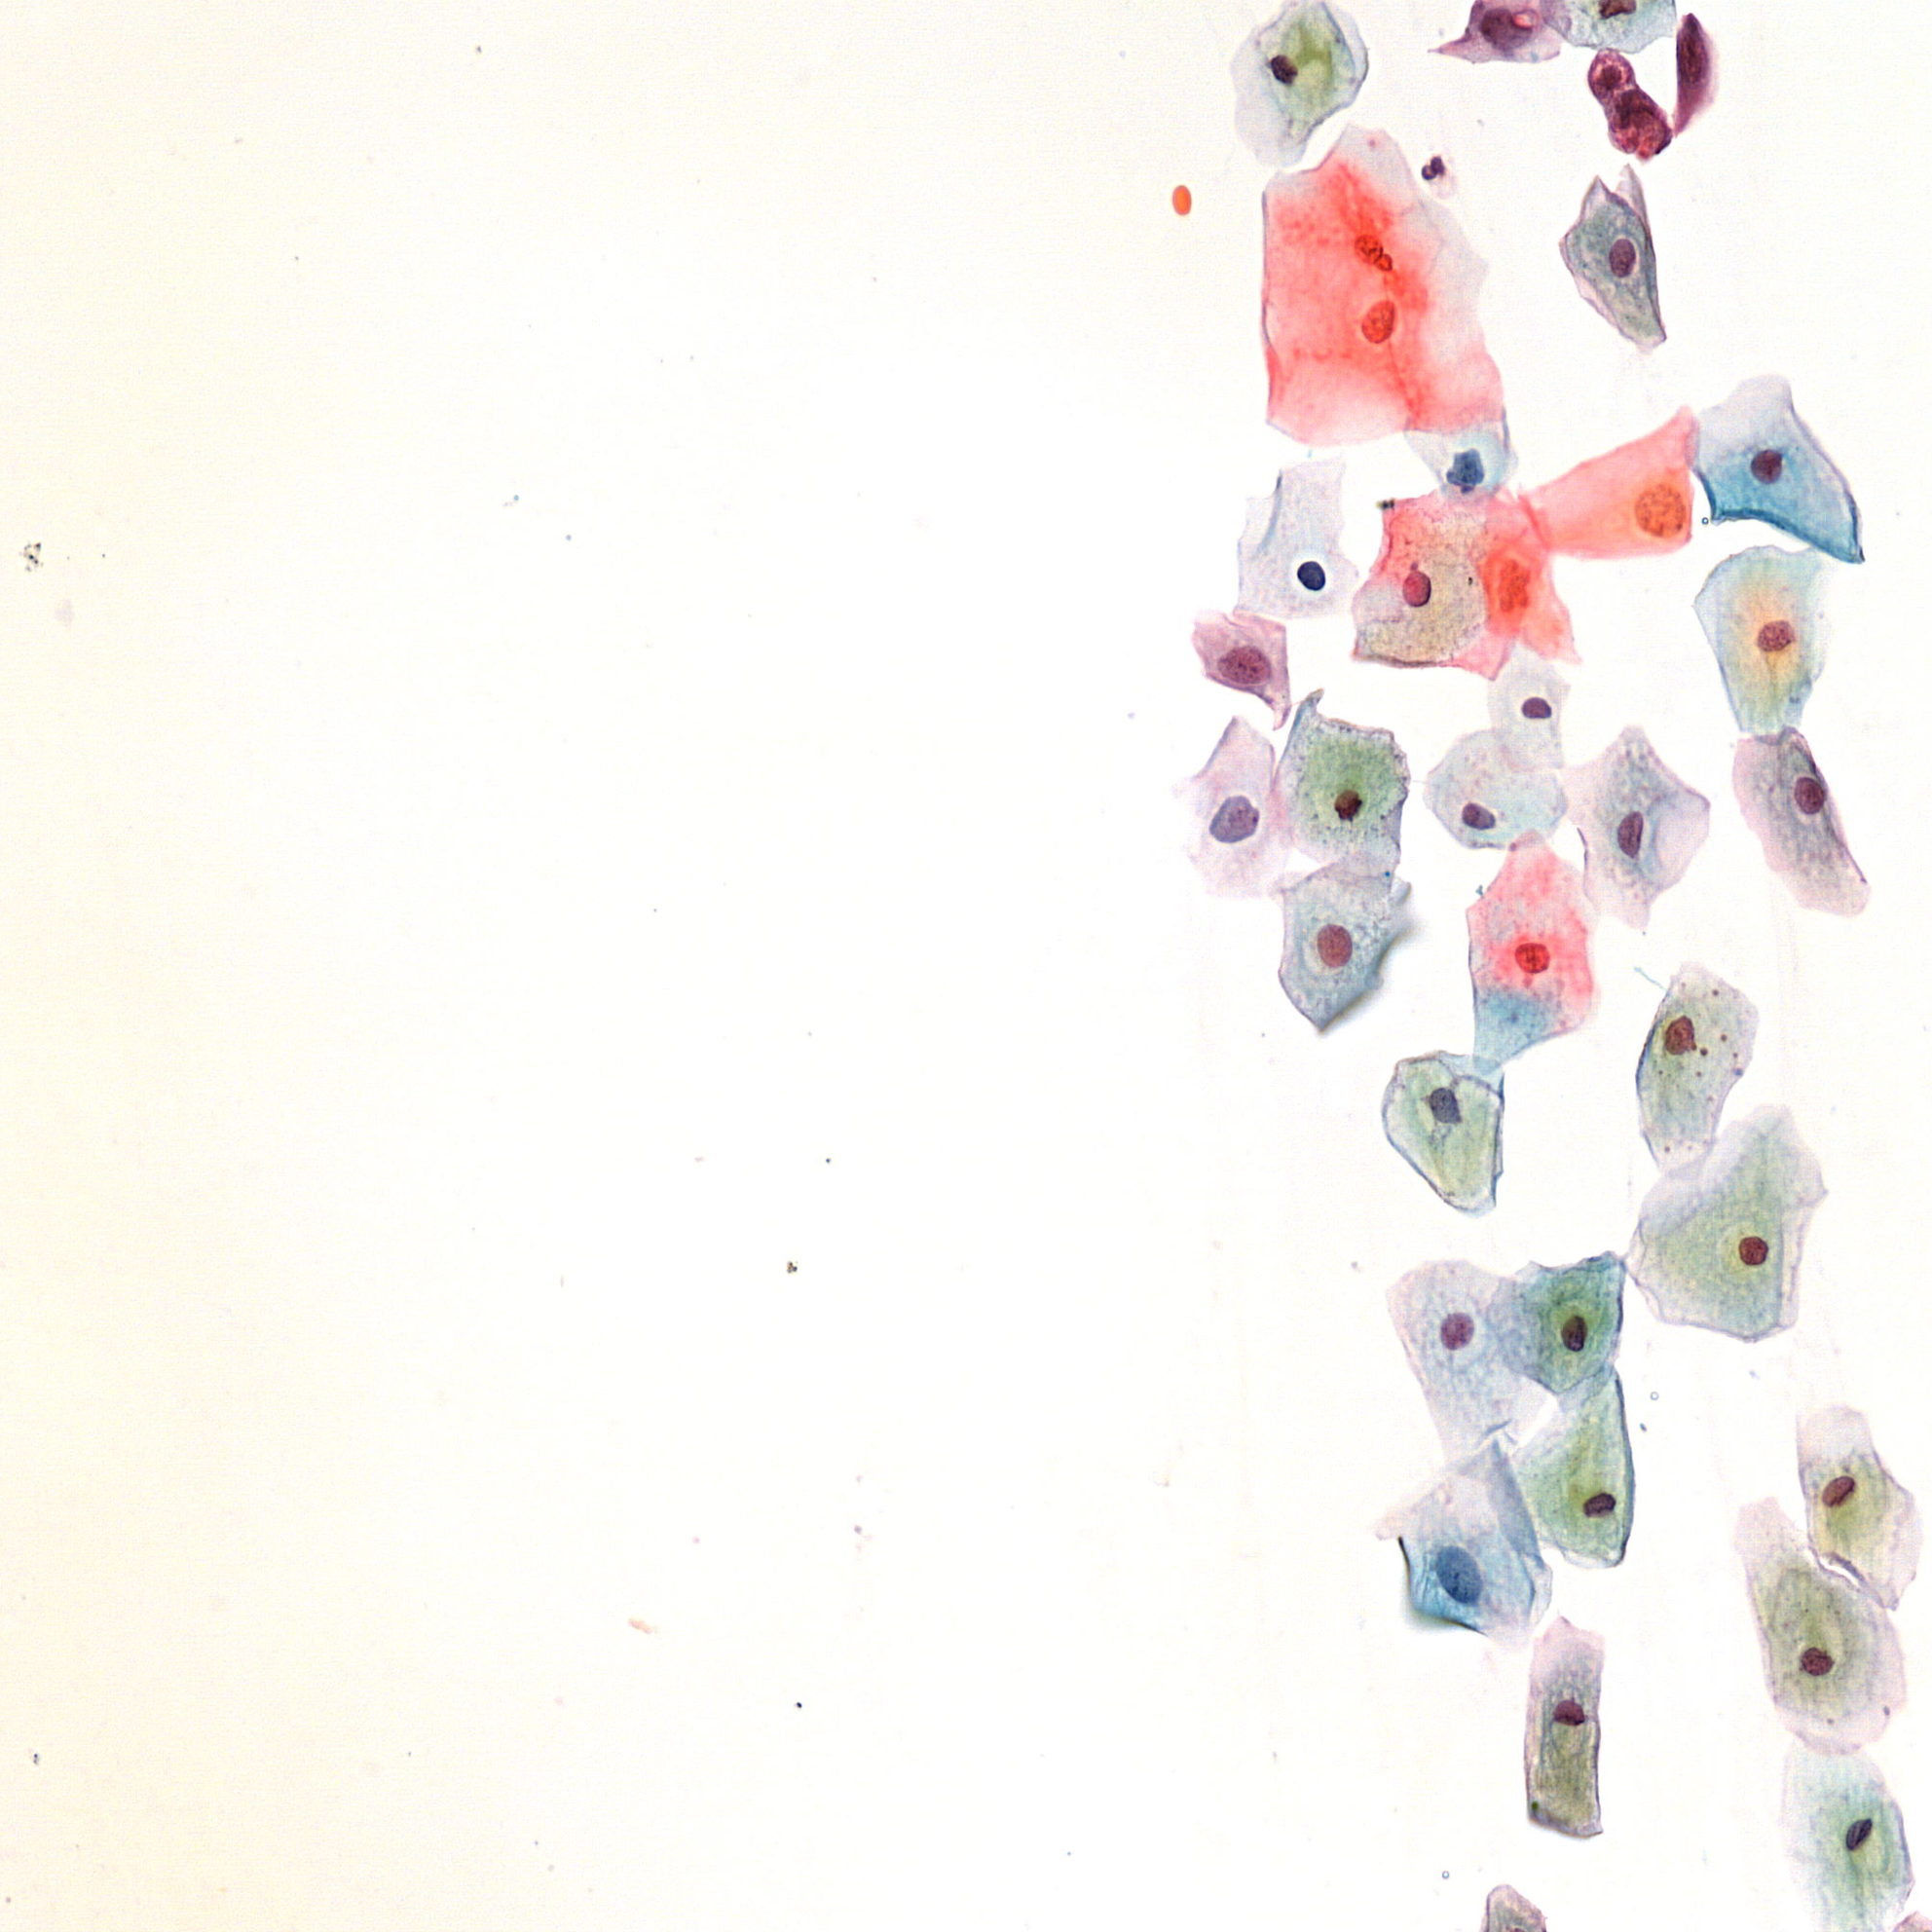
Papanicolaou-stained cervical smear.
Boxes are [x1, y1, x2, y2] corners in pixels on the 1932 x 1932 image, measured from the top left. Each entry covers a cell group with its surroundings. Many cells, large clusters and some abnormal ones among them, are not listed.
Abnormal cells (epithelial cell abnormality) at [1375, 0, 1731, 153]
Negative for intraepithelial lesion or malignancy (NILM) at [1283, 394, 1660, 771]
Negative for intraepithelial lesion or malignancy (NILM) at [1658, 676, 1932, 1003]